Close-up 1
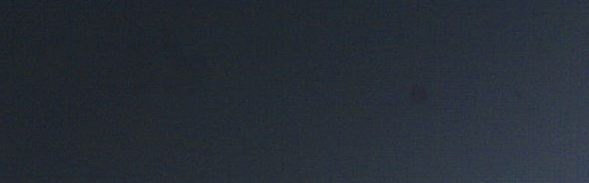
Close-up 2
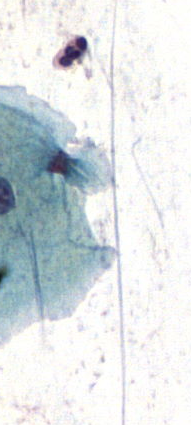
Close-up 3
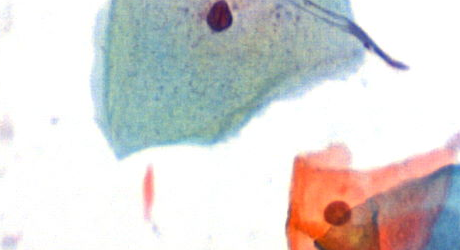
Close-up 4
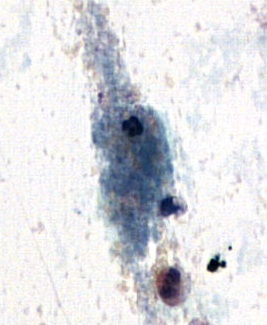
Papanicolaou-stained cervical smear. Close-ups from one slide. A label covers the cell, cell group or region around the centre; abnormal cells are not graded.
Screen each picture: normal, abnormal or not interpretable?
Close-up 1: not suitable for evaluation
Close-up 2: not suitable for evaluation
Close-up 3: not suitable for evaluation
Close-up 4: not suitable for evaluation